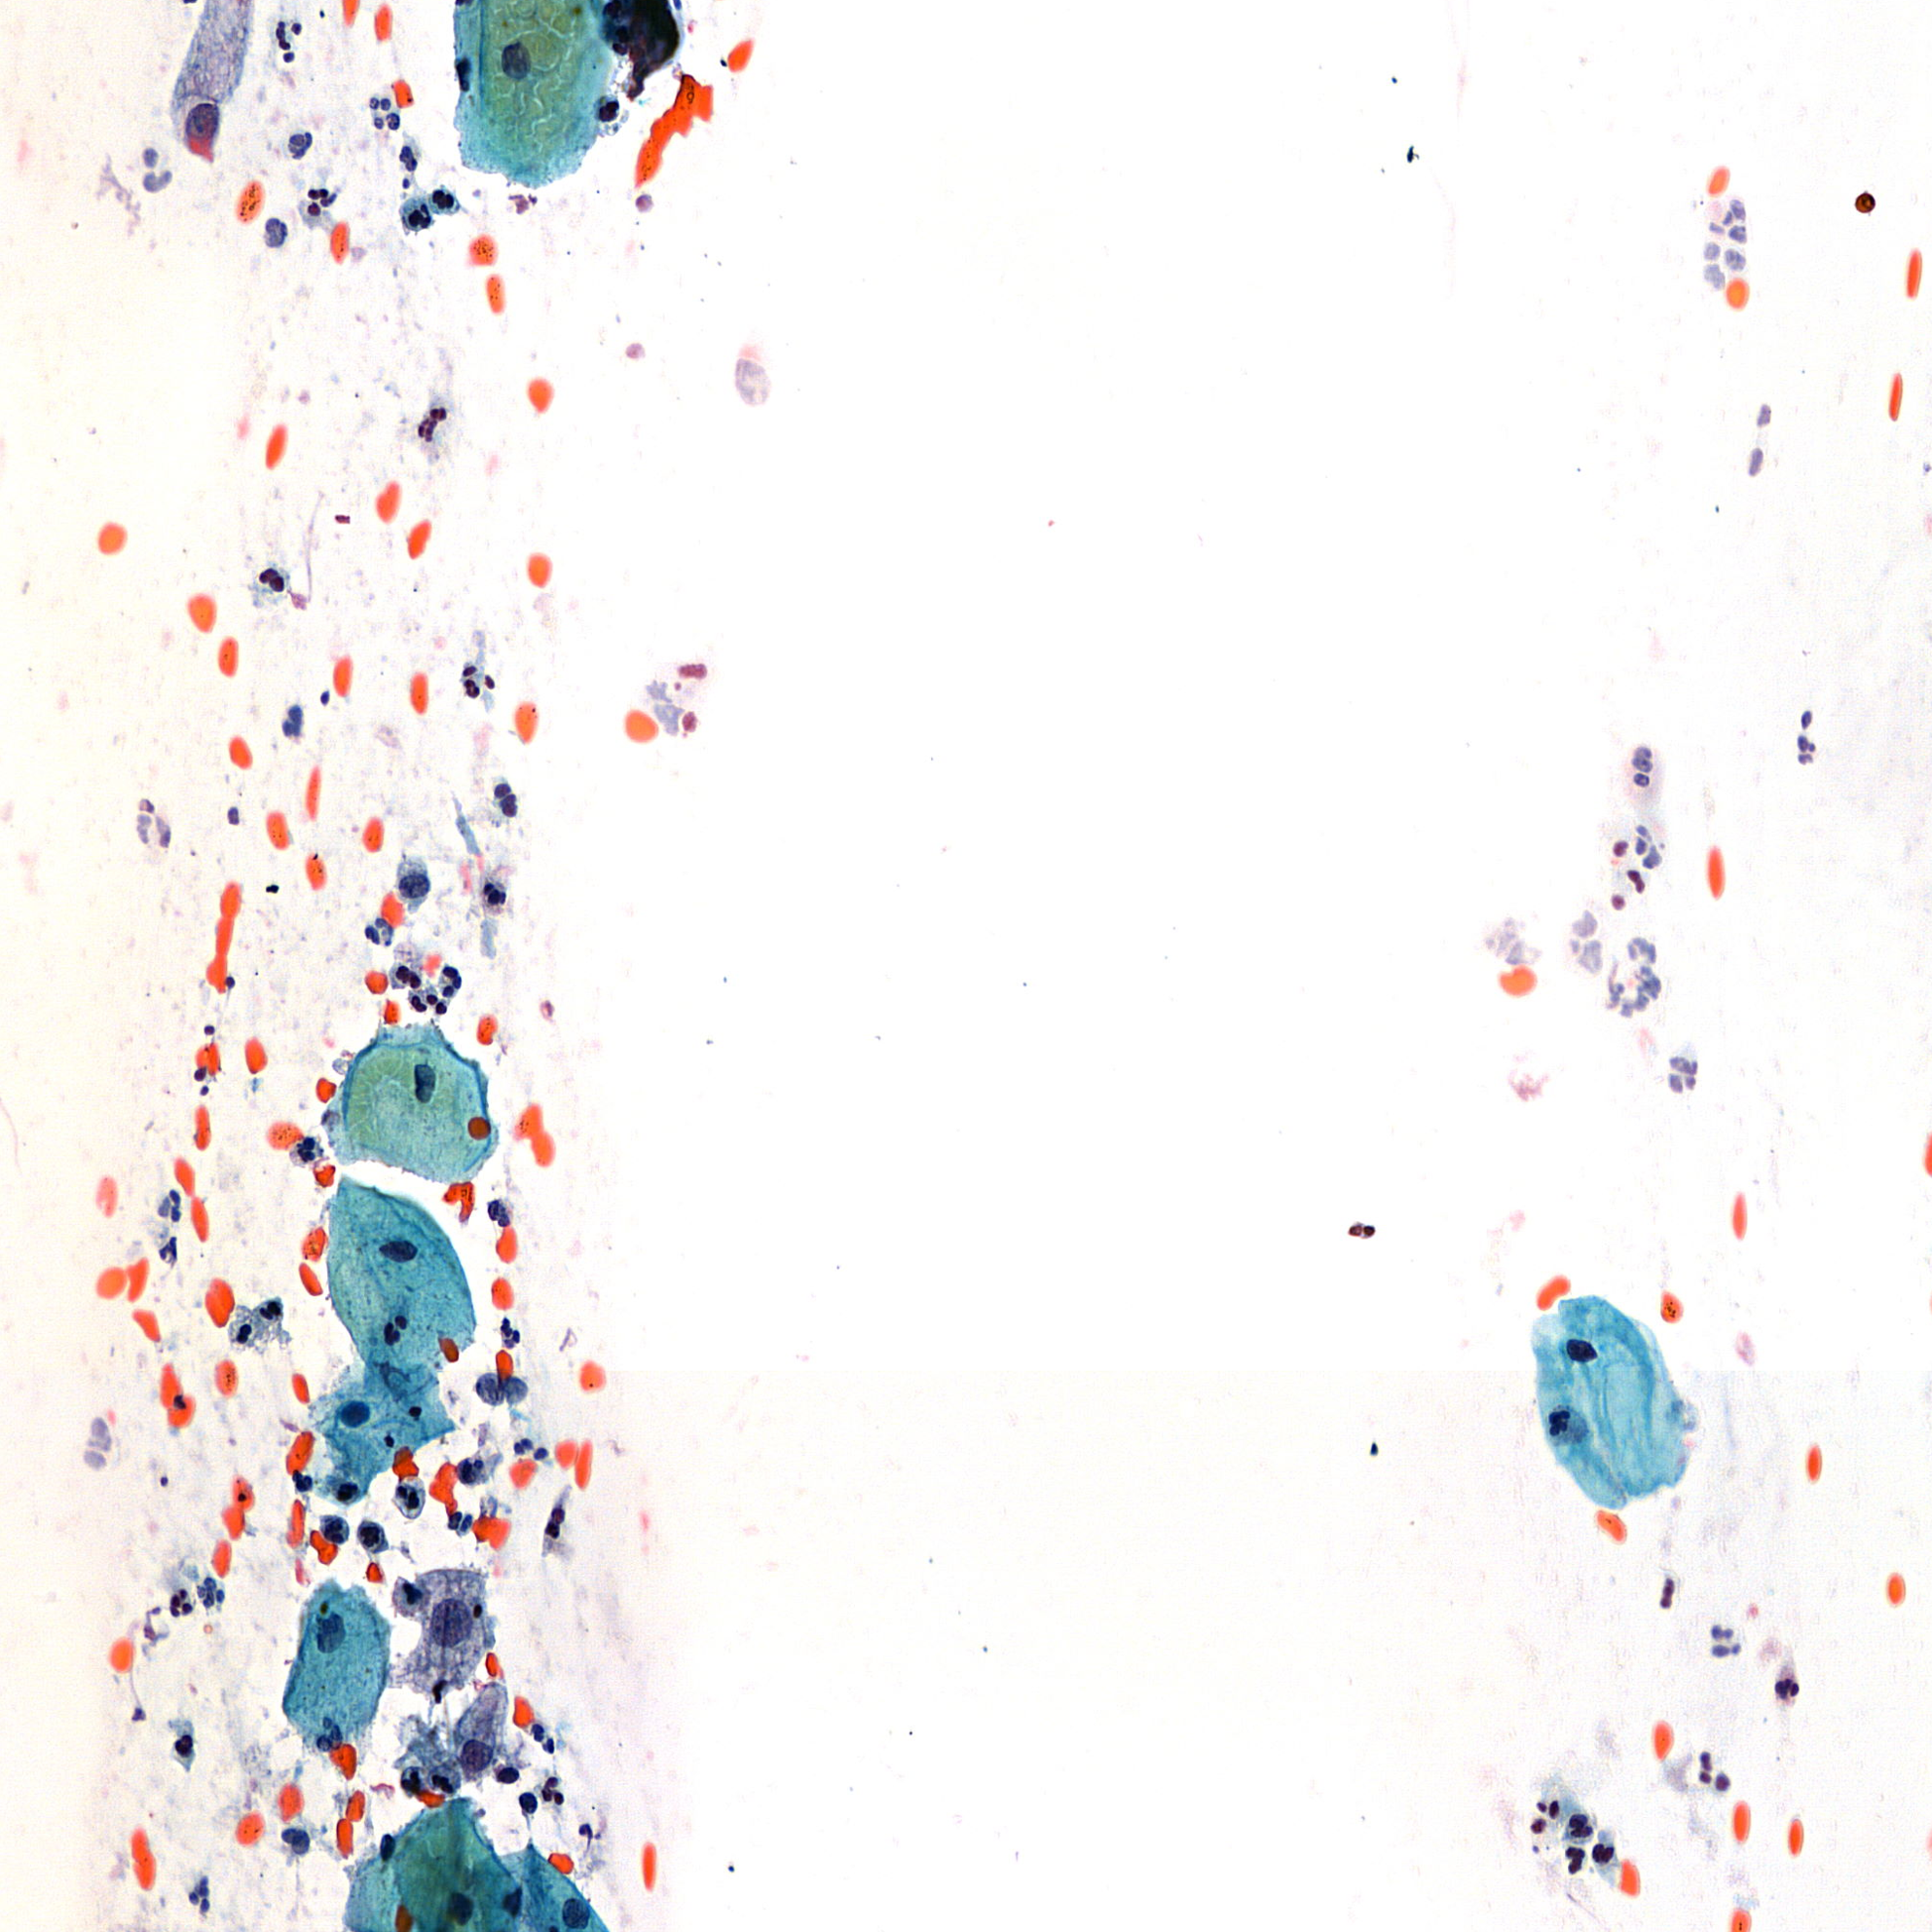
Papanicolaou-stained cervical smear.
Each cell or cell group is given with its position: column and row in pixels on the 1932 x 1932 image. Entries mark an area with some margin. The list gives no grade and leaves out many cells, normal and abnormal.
Normal, NILM: column 536, row 108; column 409, row 1107; column 1610, row 1402